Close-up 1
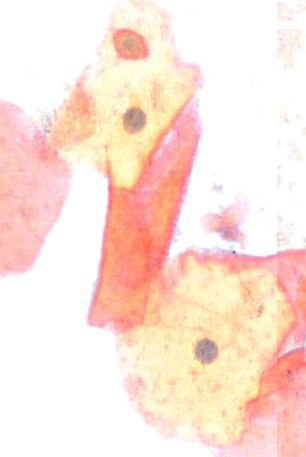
Conventional Pap smear, Papanicolaou stain, scanned with a 20x objective.
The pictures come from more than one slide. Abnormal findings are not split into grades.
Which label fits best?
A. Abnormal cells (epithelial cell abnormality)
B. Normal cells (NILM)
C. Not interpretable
B. Normal cells (NILM)
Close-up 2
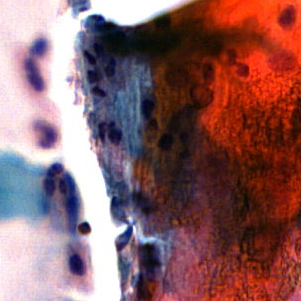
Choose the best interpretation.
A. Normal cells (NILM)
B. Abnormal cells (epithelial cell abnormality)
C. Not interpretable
C. Not interpretable